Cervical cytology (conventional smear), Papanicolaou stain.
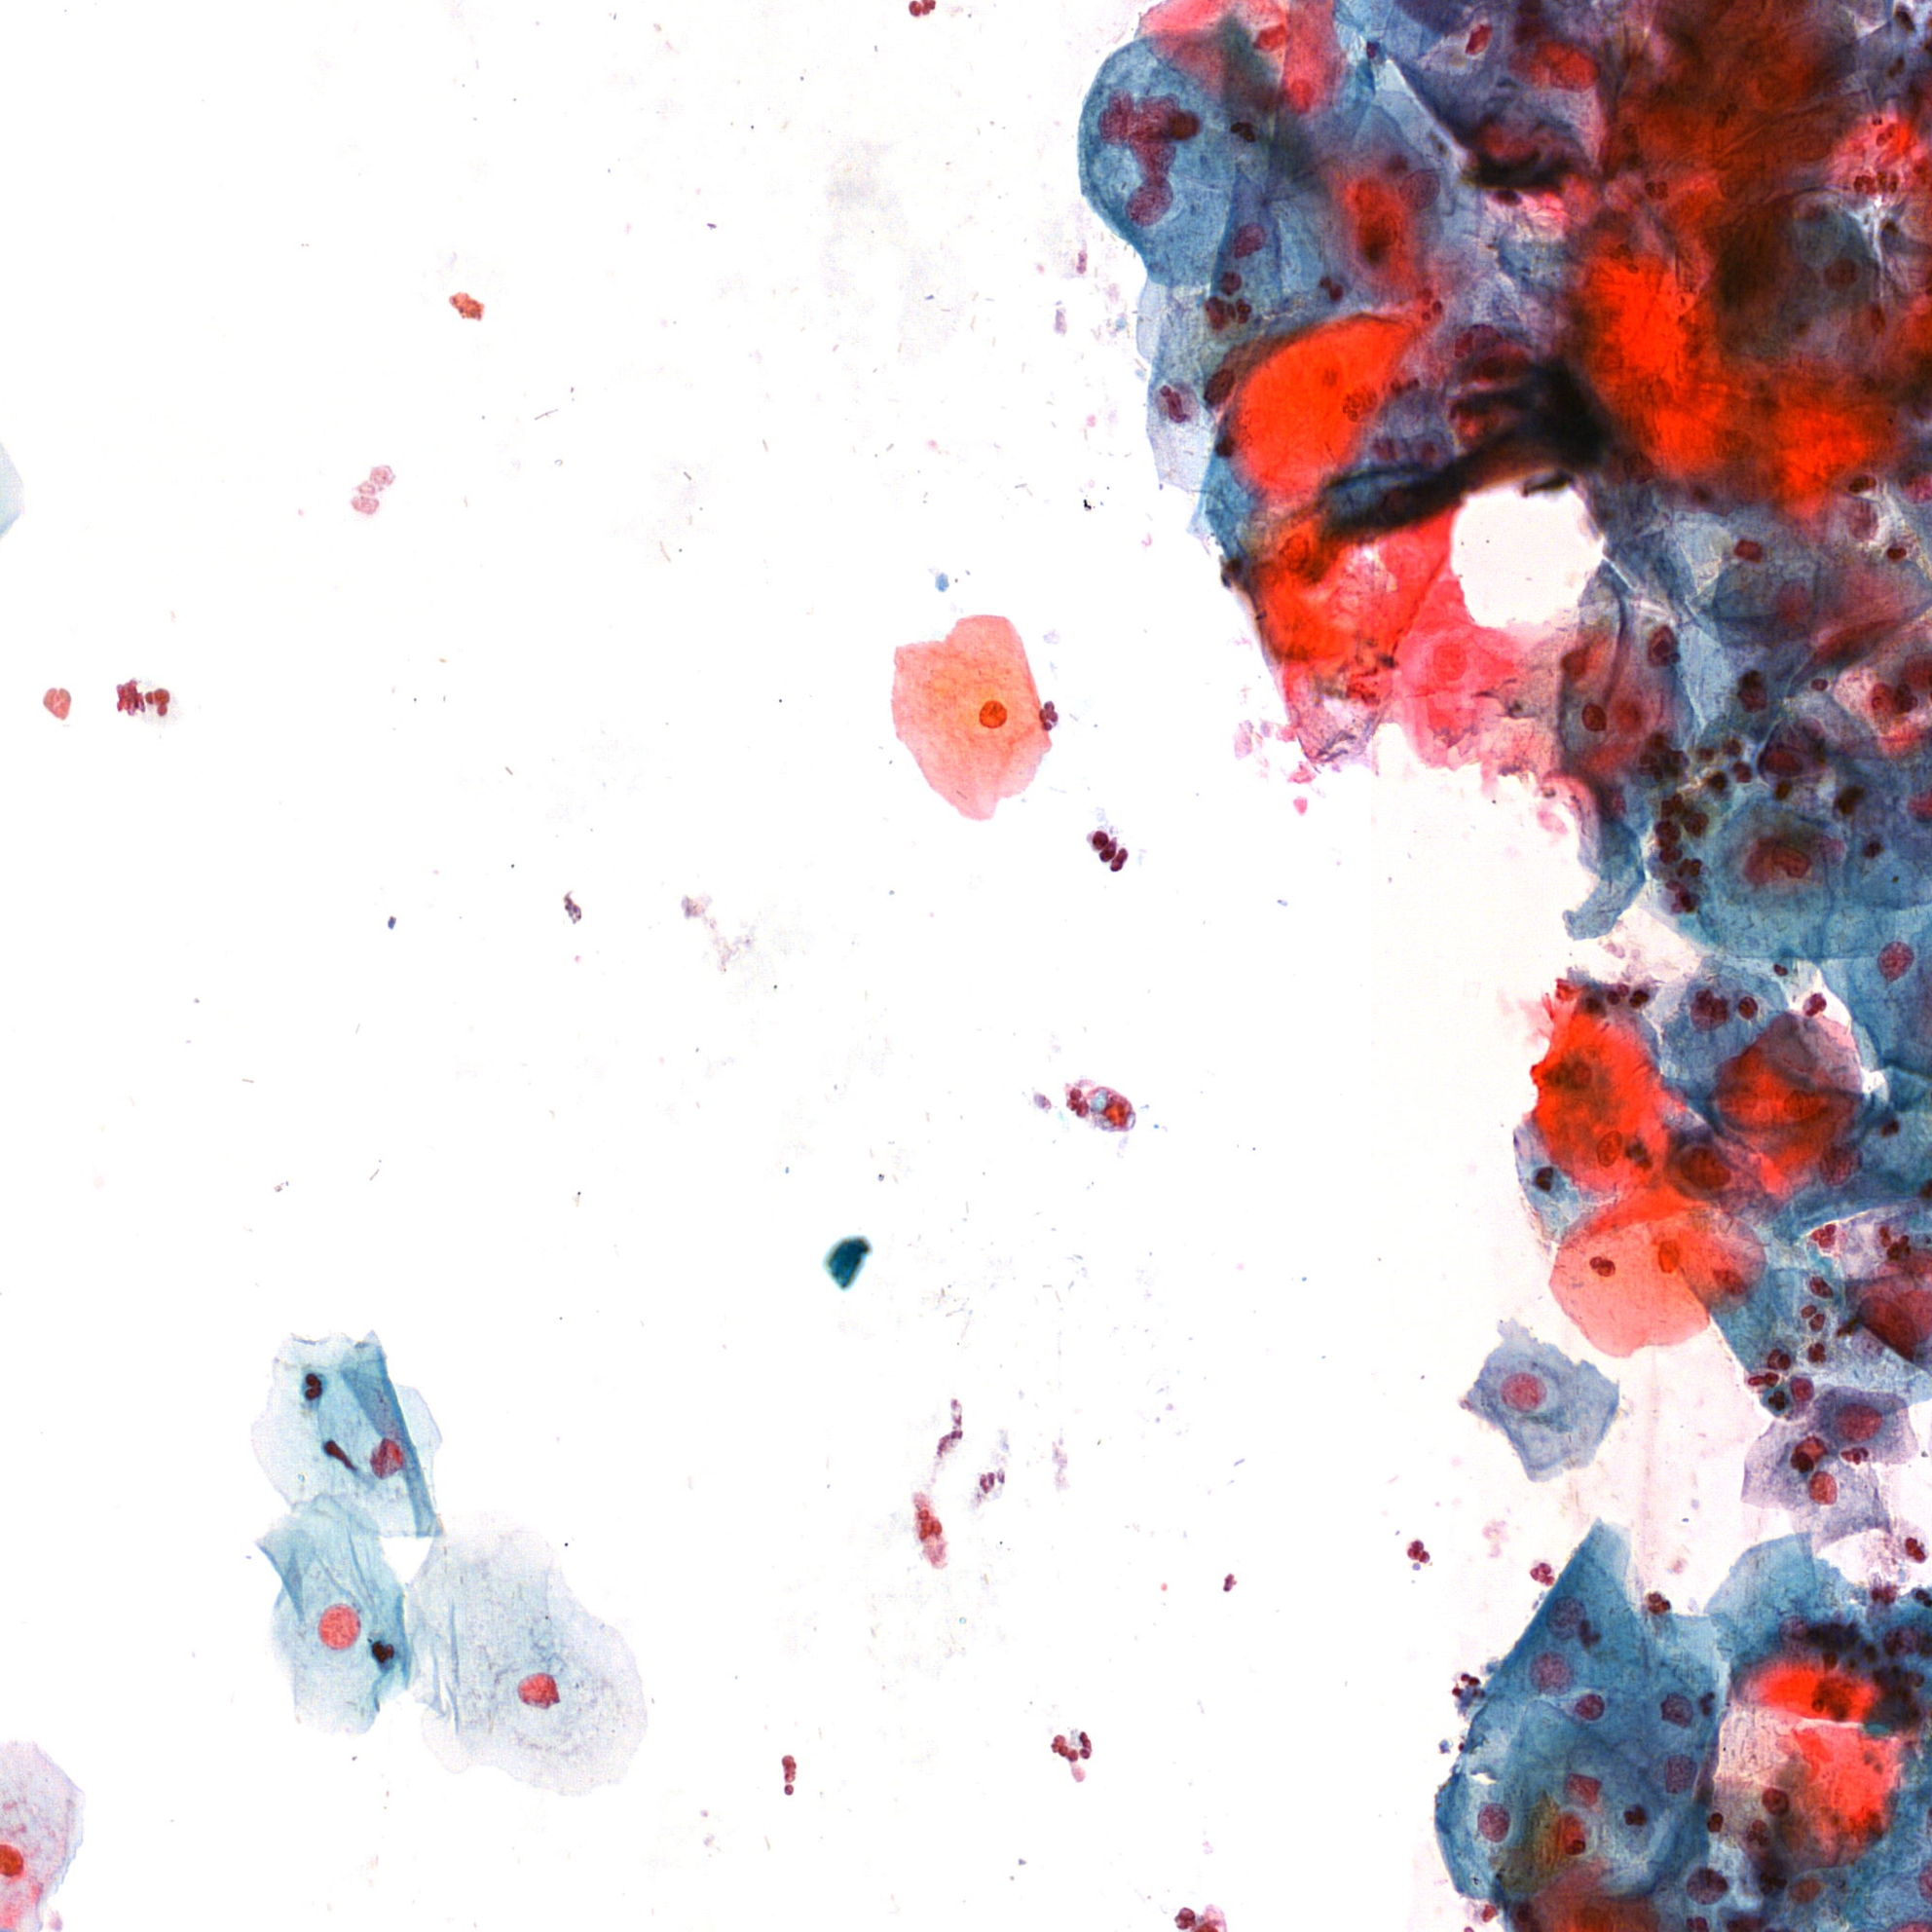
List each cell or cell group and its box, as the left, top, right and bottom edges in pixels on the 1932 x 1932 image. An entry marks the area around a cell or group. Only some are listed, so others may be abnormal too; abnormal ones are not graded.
Negative for intraepithelial lesion or malignancy (NILM) at left=1712, top=781, right=1932, bottom=1155